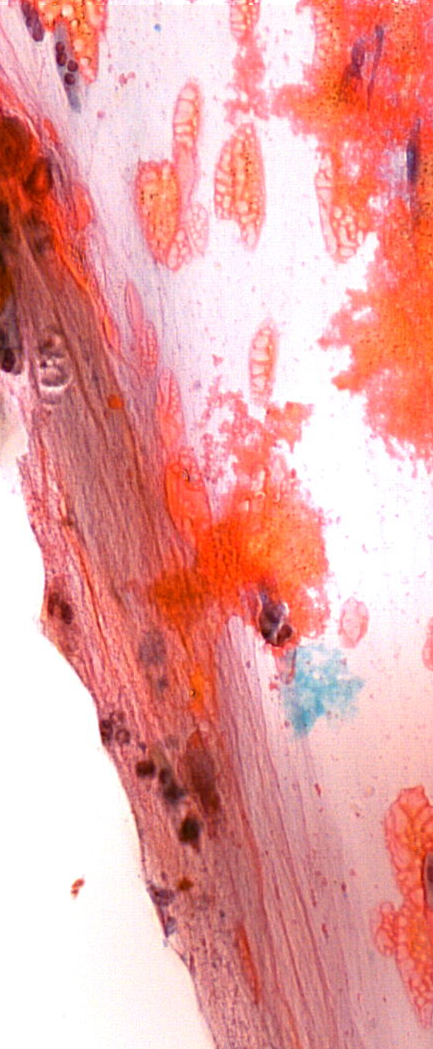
Papanicolaou-stained cervical smear.
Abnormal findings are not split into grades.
Screening result: unsuitable for assessment